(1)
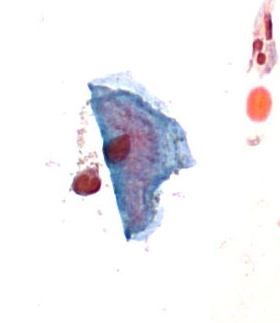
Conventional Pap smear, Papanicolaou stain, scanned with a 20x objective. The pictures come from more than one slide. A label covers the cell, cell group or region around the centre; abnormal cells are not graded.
Read as negative for intraepithelial lesion or malignancy (NILM).
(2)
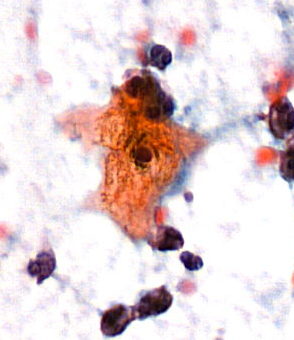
Negative for intraepithelial lesion or malignancy (NILM).
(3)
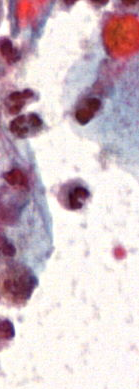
Seen here: unsuitable for assessment.